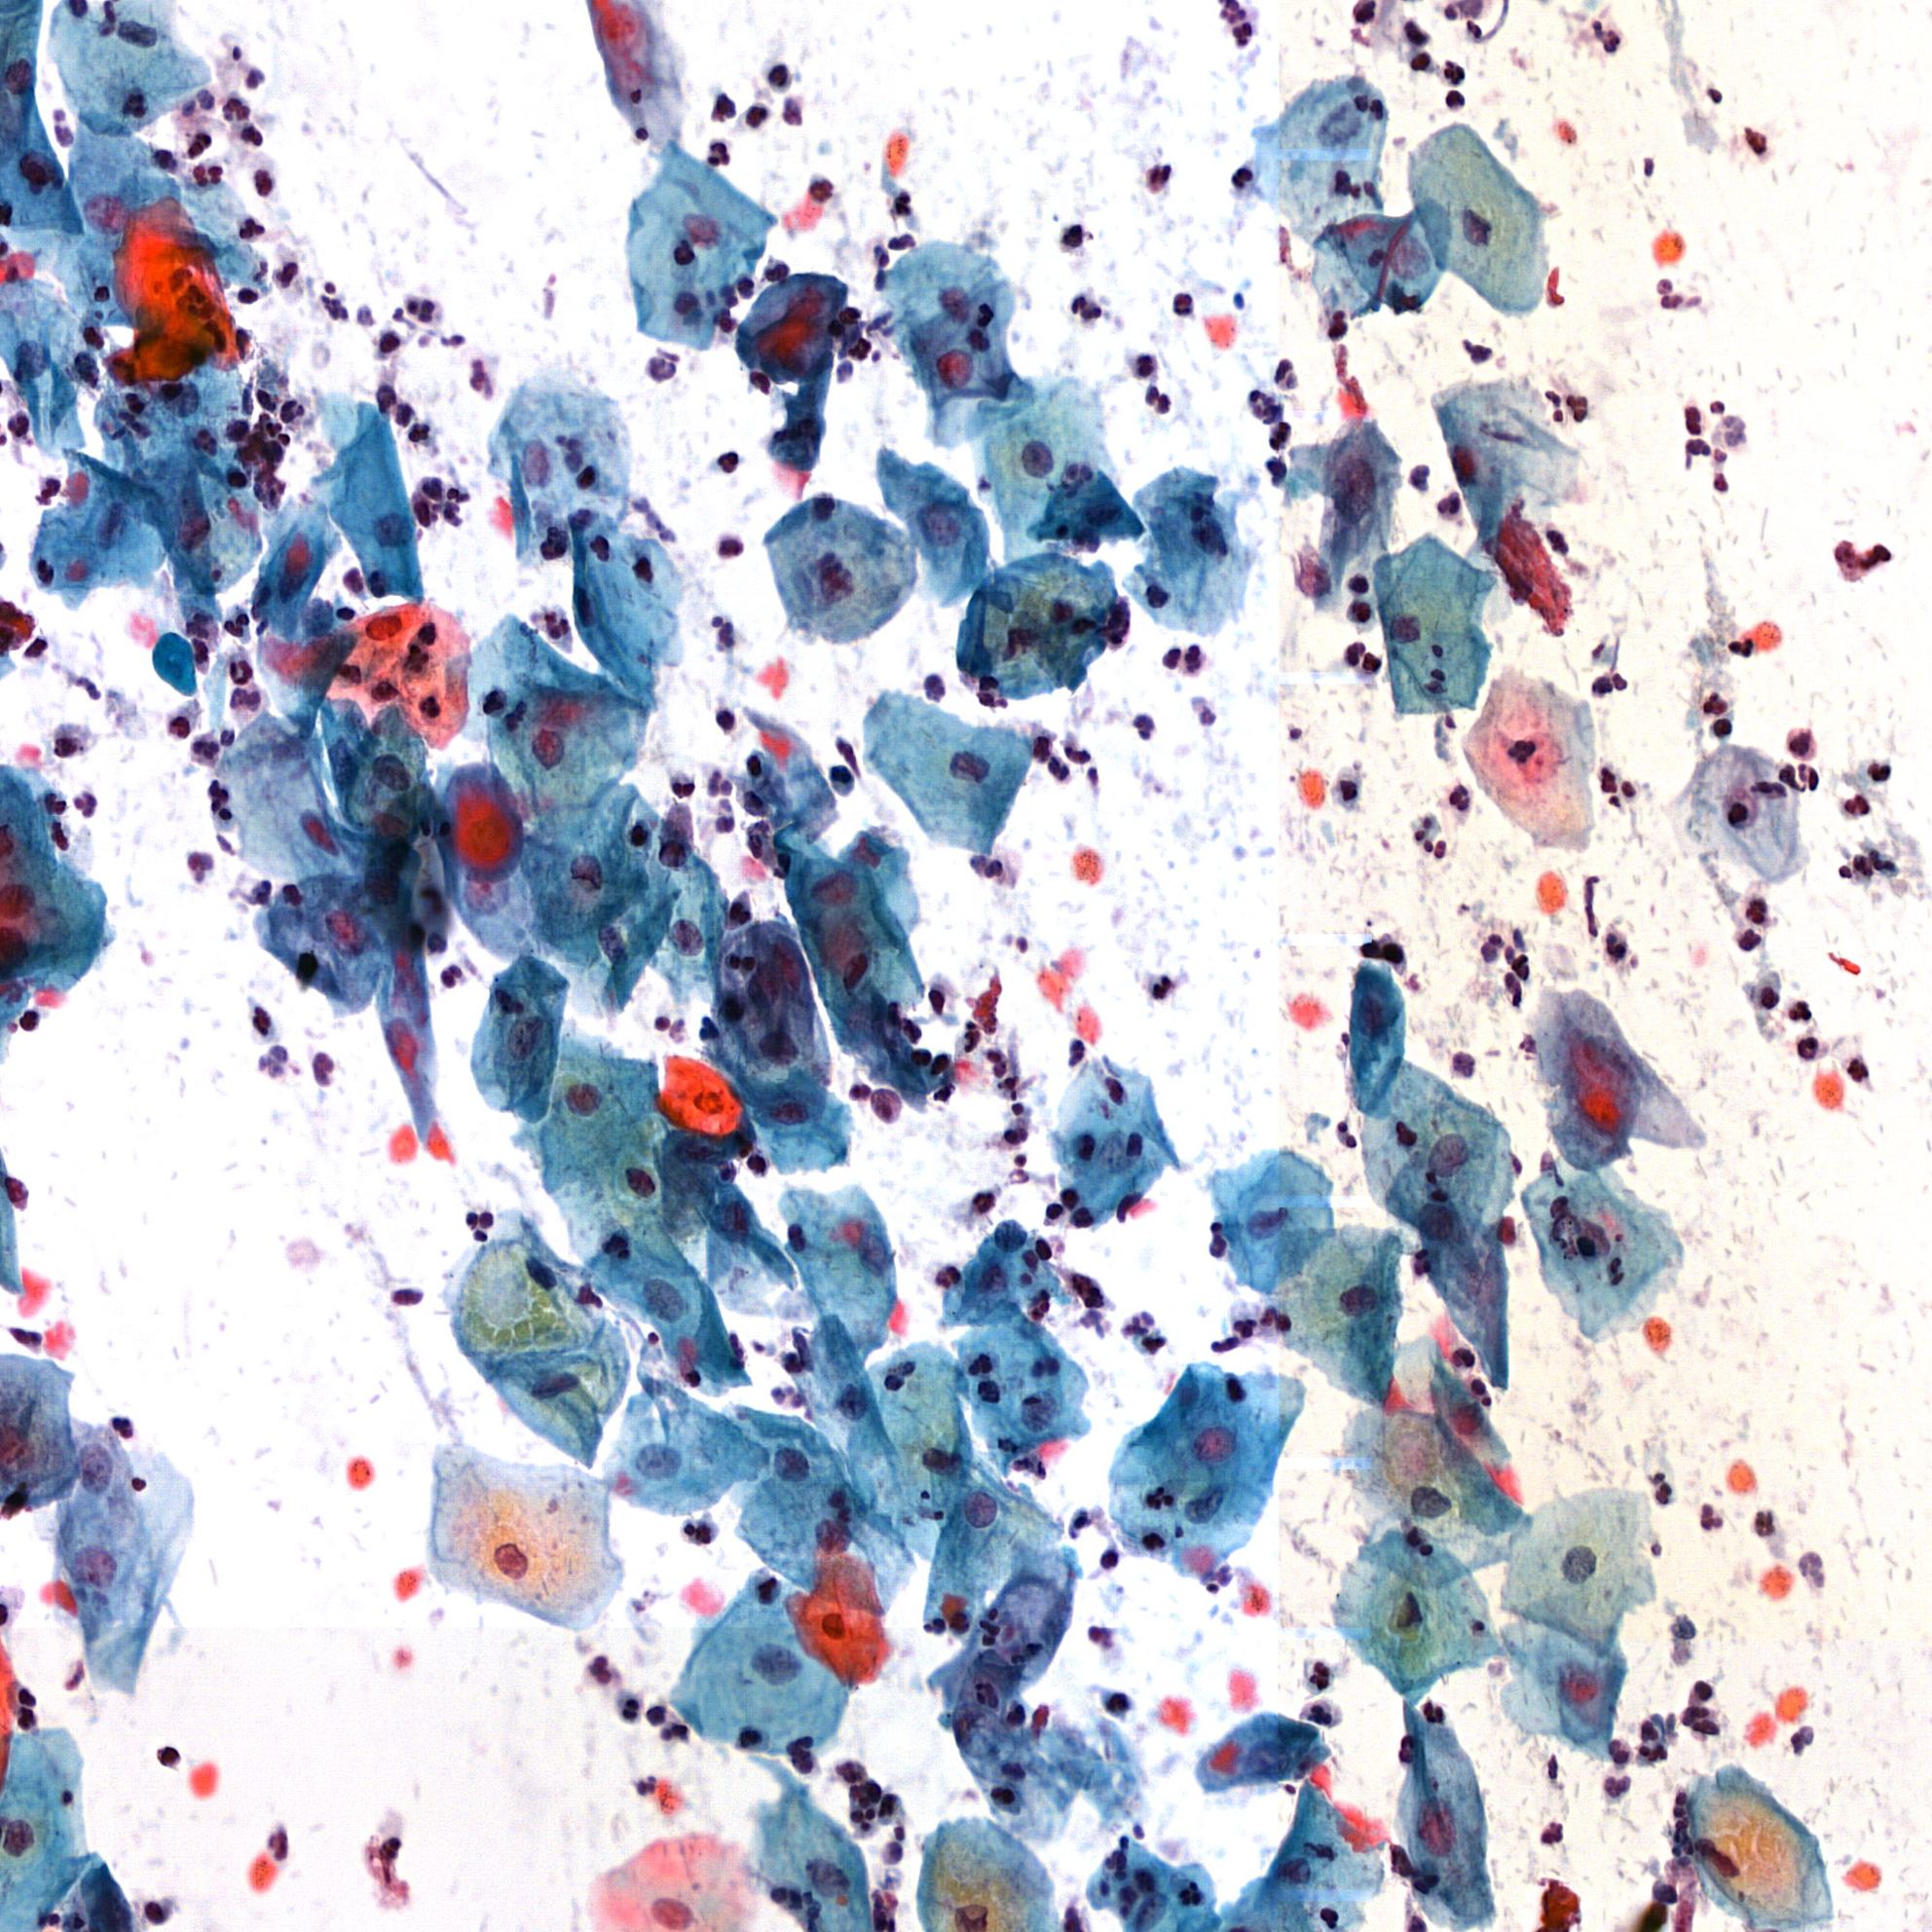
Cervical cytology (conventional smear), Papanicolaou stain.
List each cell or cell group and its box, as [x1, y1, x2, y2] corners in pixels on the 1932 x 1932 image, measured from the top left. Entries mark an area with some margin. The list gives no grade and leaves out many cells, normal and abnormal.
Not interpretable at [540, 0, 768, 222]
Normal cells (NILM) at [1354, 294, 1663, 635]
Normal cells (NILM) at [218, 312, 512, 680]
Normal cells (NILM) at [1602, 661, 1892, 965]
Normal cells (NILM) at [968, 973, 1266, 1313]
Epithelial cell abnormality at [1316, 1632, 1582, 1932]
Not interpretable at [512, 1756, 821, 1932]